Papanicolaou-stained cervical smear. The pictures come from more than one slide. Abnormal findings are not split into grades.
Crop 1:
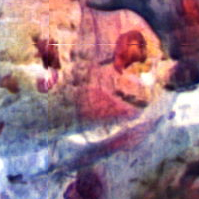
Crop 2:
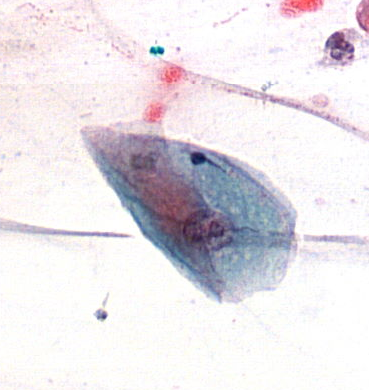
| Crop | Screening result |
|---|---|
| 1 | not suitable for evaluation |
| 2 | no epithelial abnormality (NILM) |